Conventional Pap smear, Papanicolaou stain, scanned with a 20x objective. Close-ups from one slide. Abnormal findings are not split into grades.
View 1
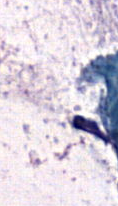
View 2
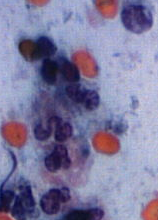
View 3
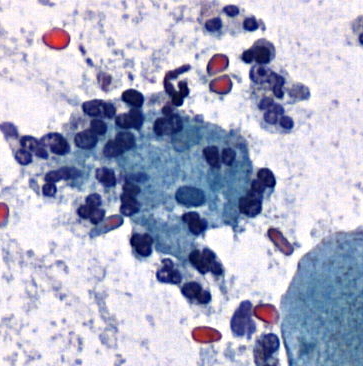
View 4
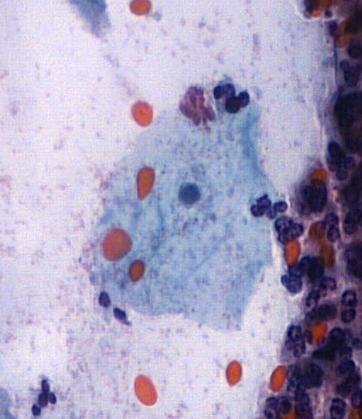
{"view_1": "not interpretable", "view_2": "not interpretable", "view_3": "not interpretable", "view_4": "normal cells (NILM)"}